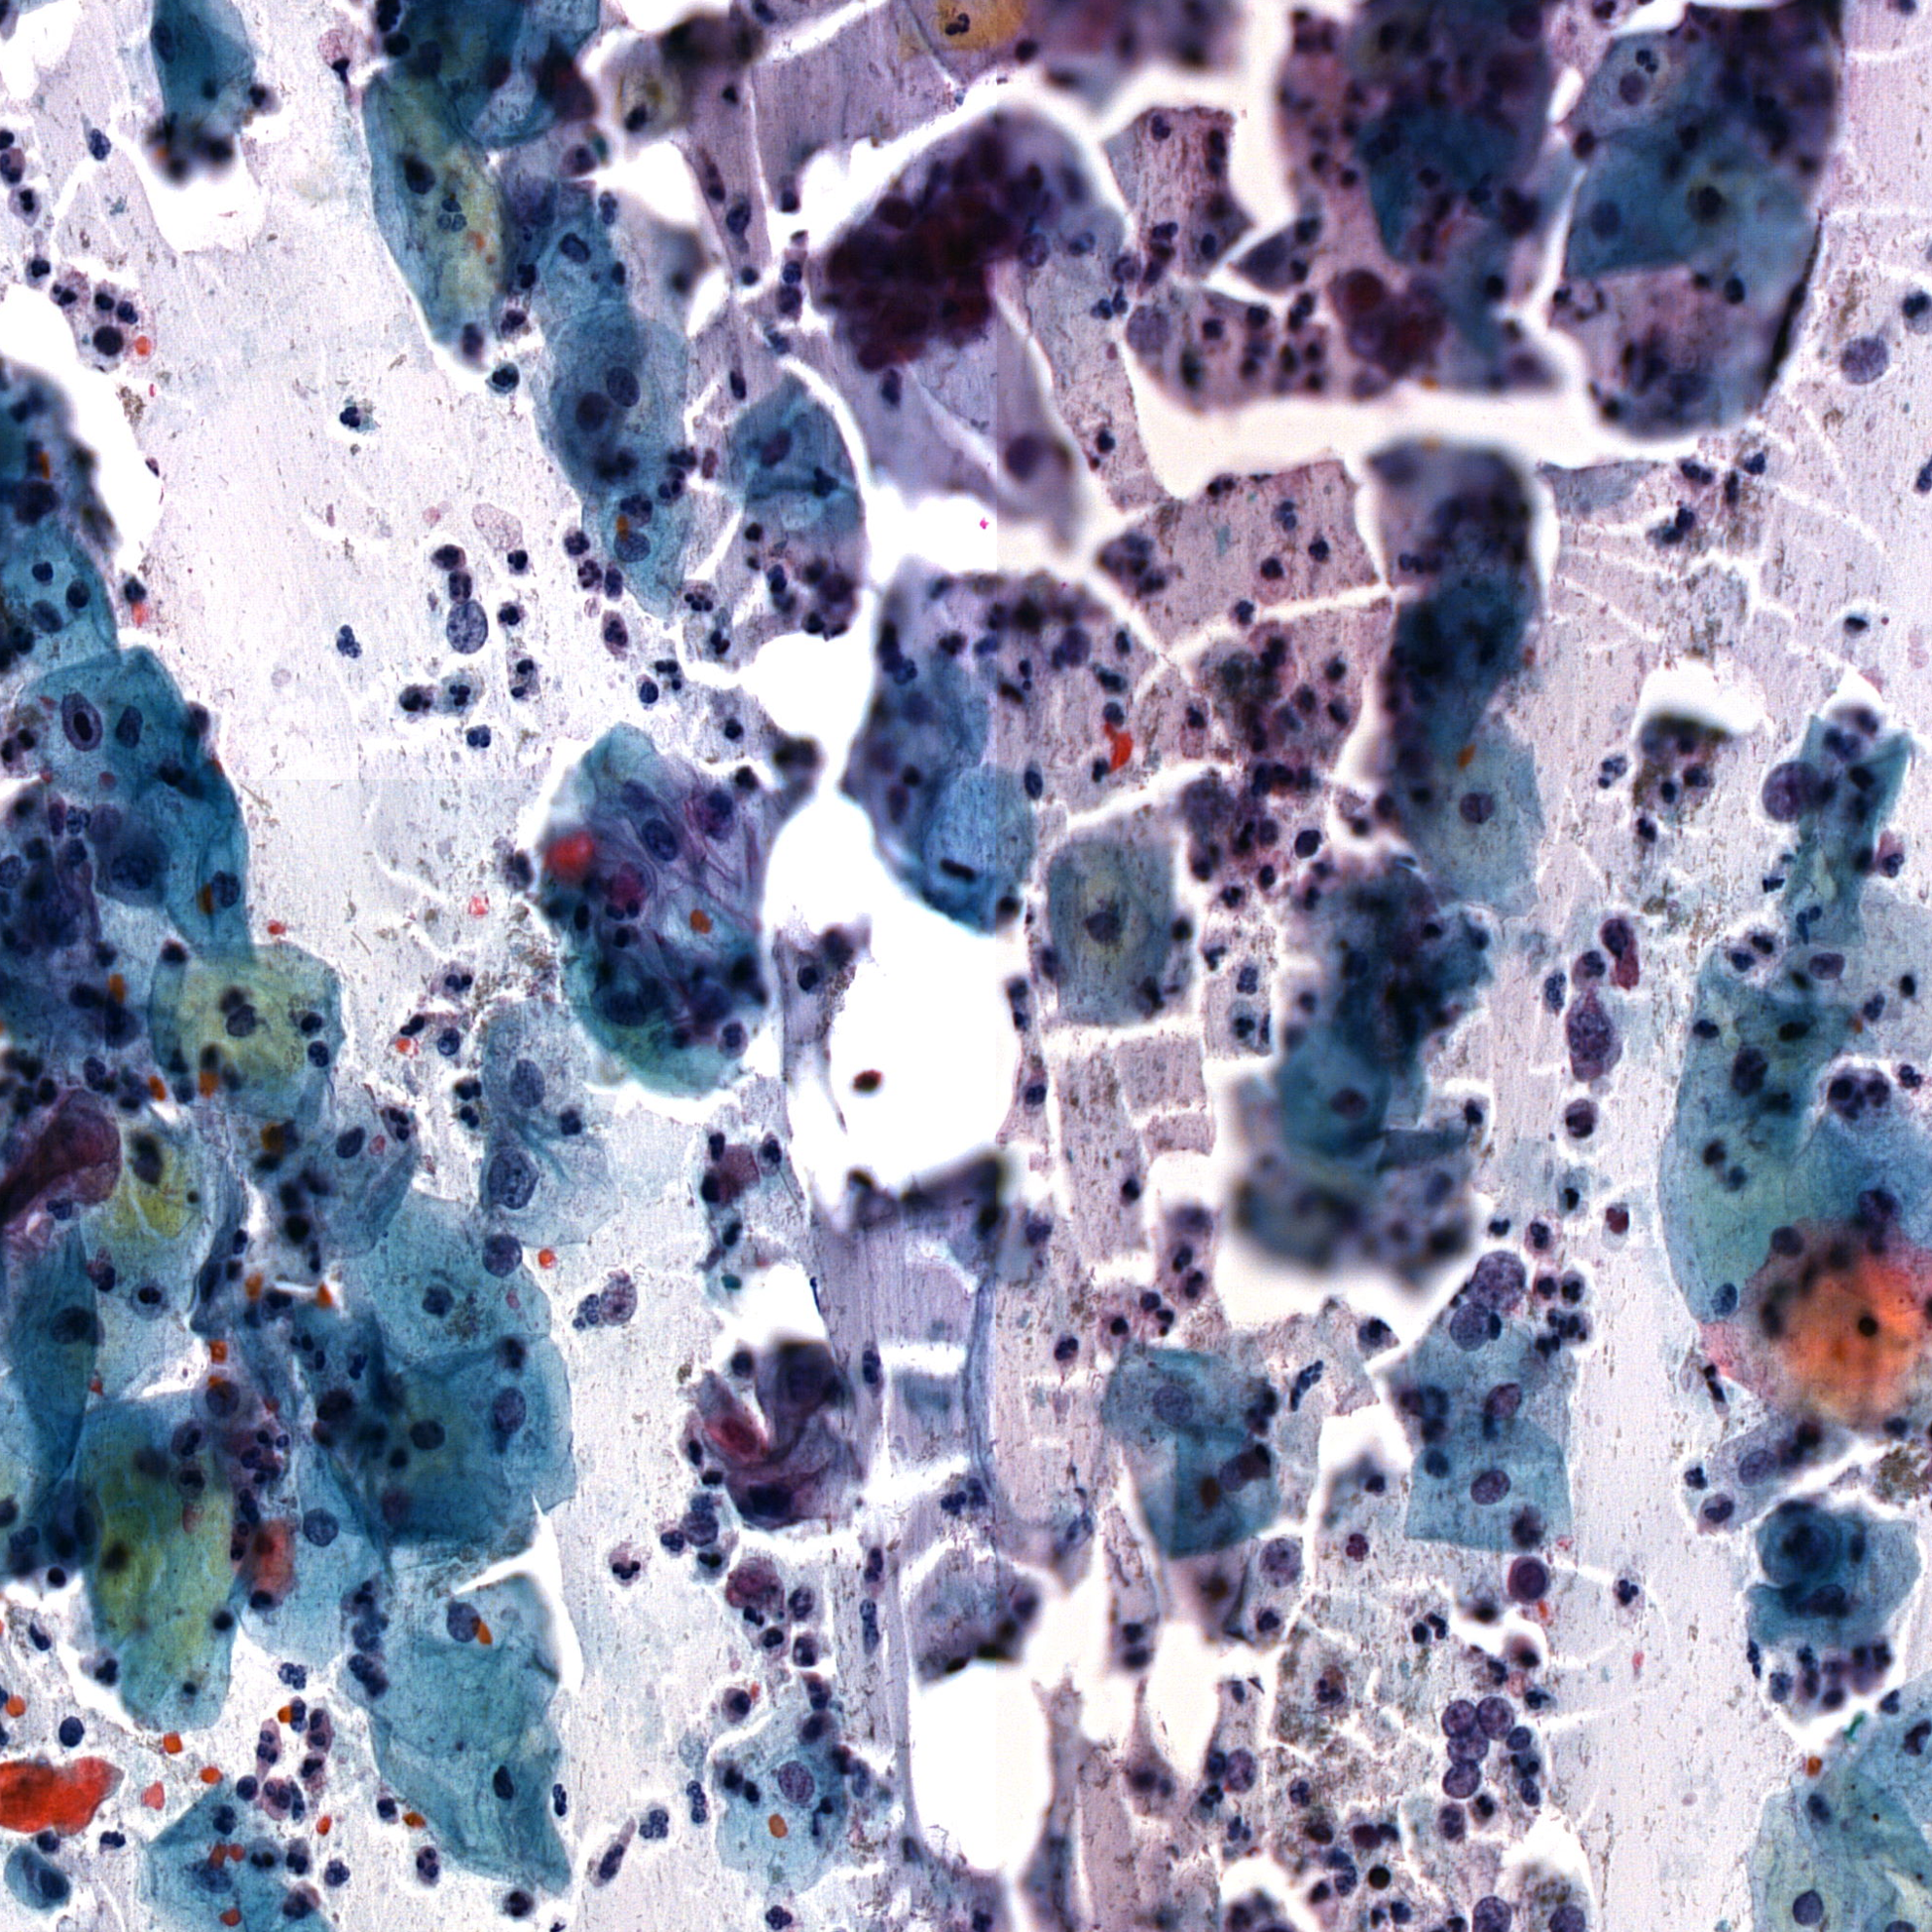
Papanicolaou-stained cervical smear.
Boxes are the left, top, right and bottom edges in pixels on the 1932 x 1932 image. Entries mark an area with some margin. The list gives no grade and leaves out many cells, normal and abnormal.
1. Normal, NILM: left=1306, top=1217, right=1664, bottom=1646
2. Normal, NILM: left=1002, top=1255, right=1369, bottom=1663
3. Abnormal epithelial cells: left=0, top=1483, right=322, bottom=1822